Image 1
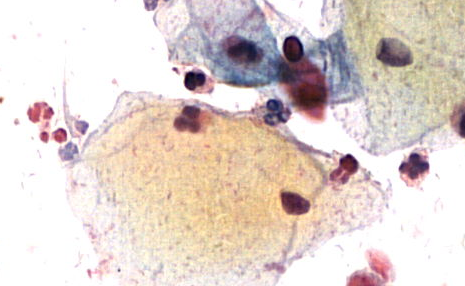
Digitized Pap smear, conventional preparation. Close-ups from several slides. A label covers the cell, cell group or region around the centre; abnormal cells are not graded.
Read as normal, NILM.
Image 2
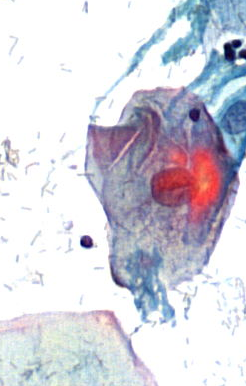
Classified as normal, NILM.
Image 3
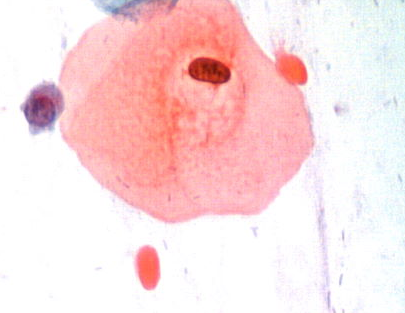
Seen here: normal, NILM.
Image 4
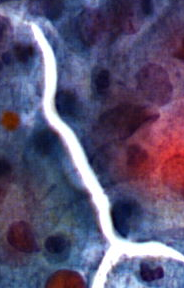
Normal, NILM.
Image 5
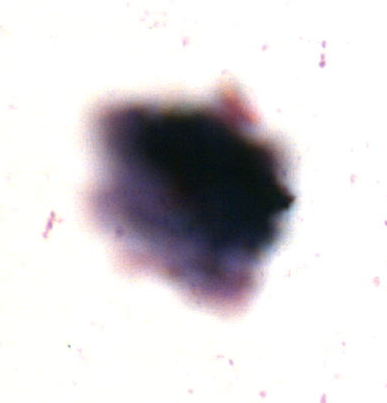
Classified as not suitable for evaluation.